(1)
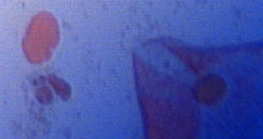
Conventional Pap smear, Papanicolaou stain, scanned with a 20x objective.
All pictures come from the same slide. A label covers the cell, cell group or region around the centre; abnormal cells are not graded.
{"screening_result": "not interpretable"}
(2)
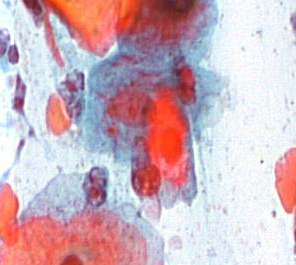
{"screening_result": "normal cells (NILM)"}
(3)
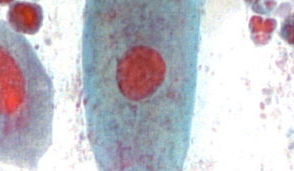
{"screening_result": "abnormal cells (epithelial cell abnormality)"}
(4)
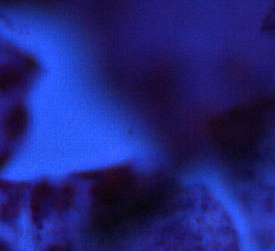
{"screening_result": "not interpretable"}
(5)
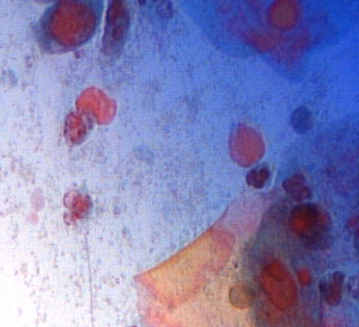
{"screening_result": "not interpretable"}